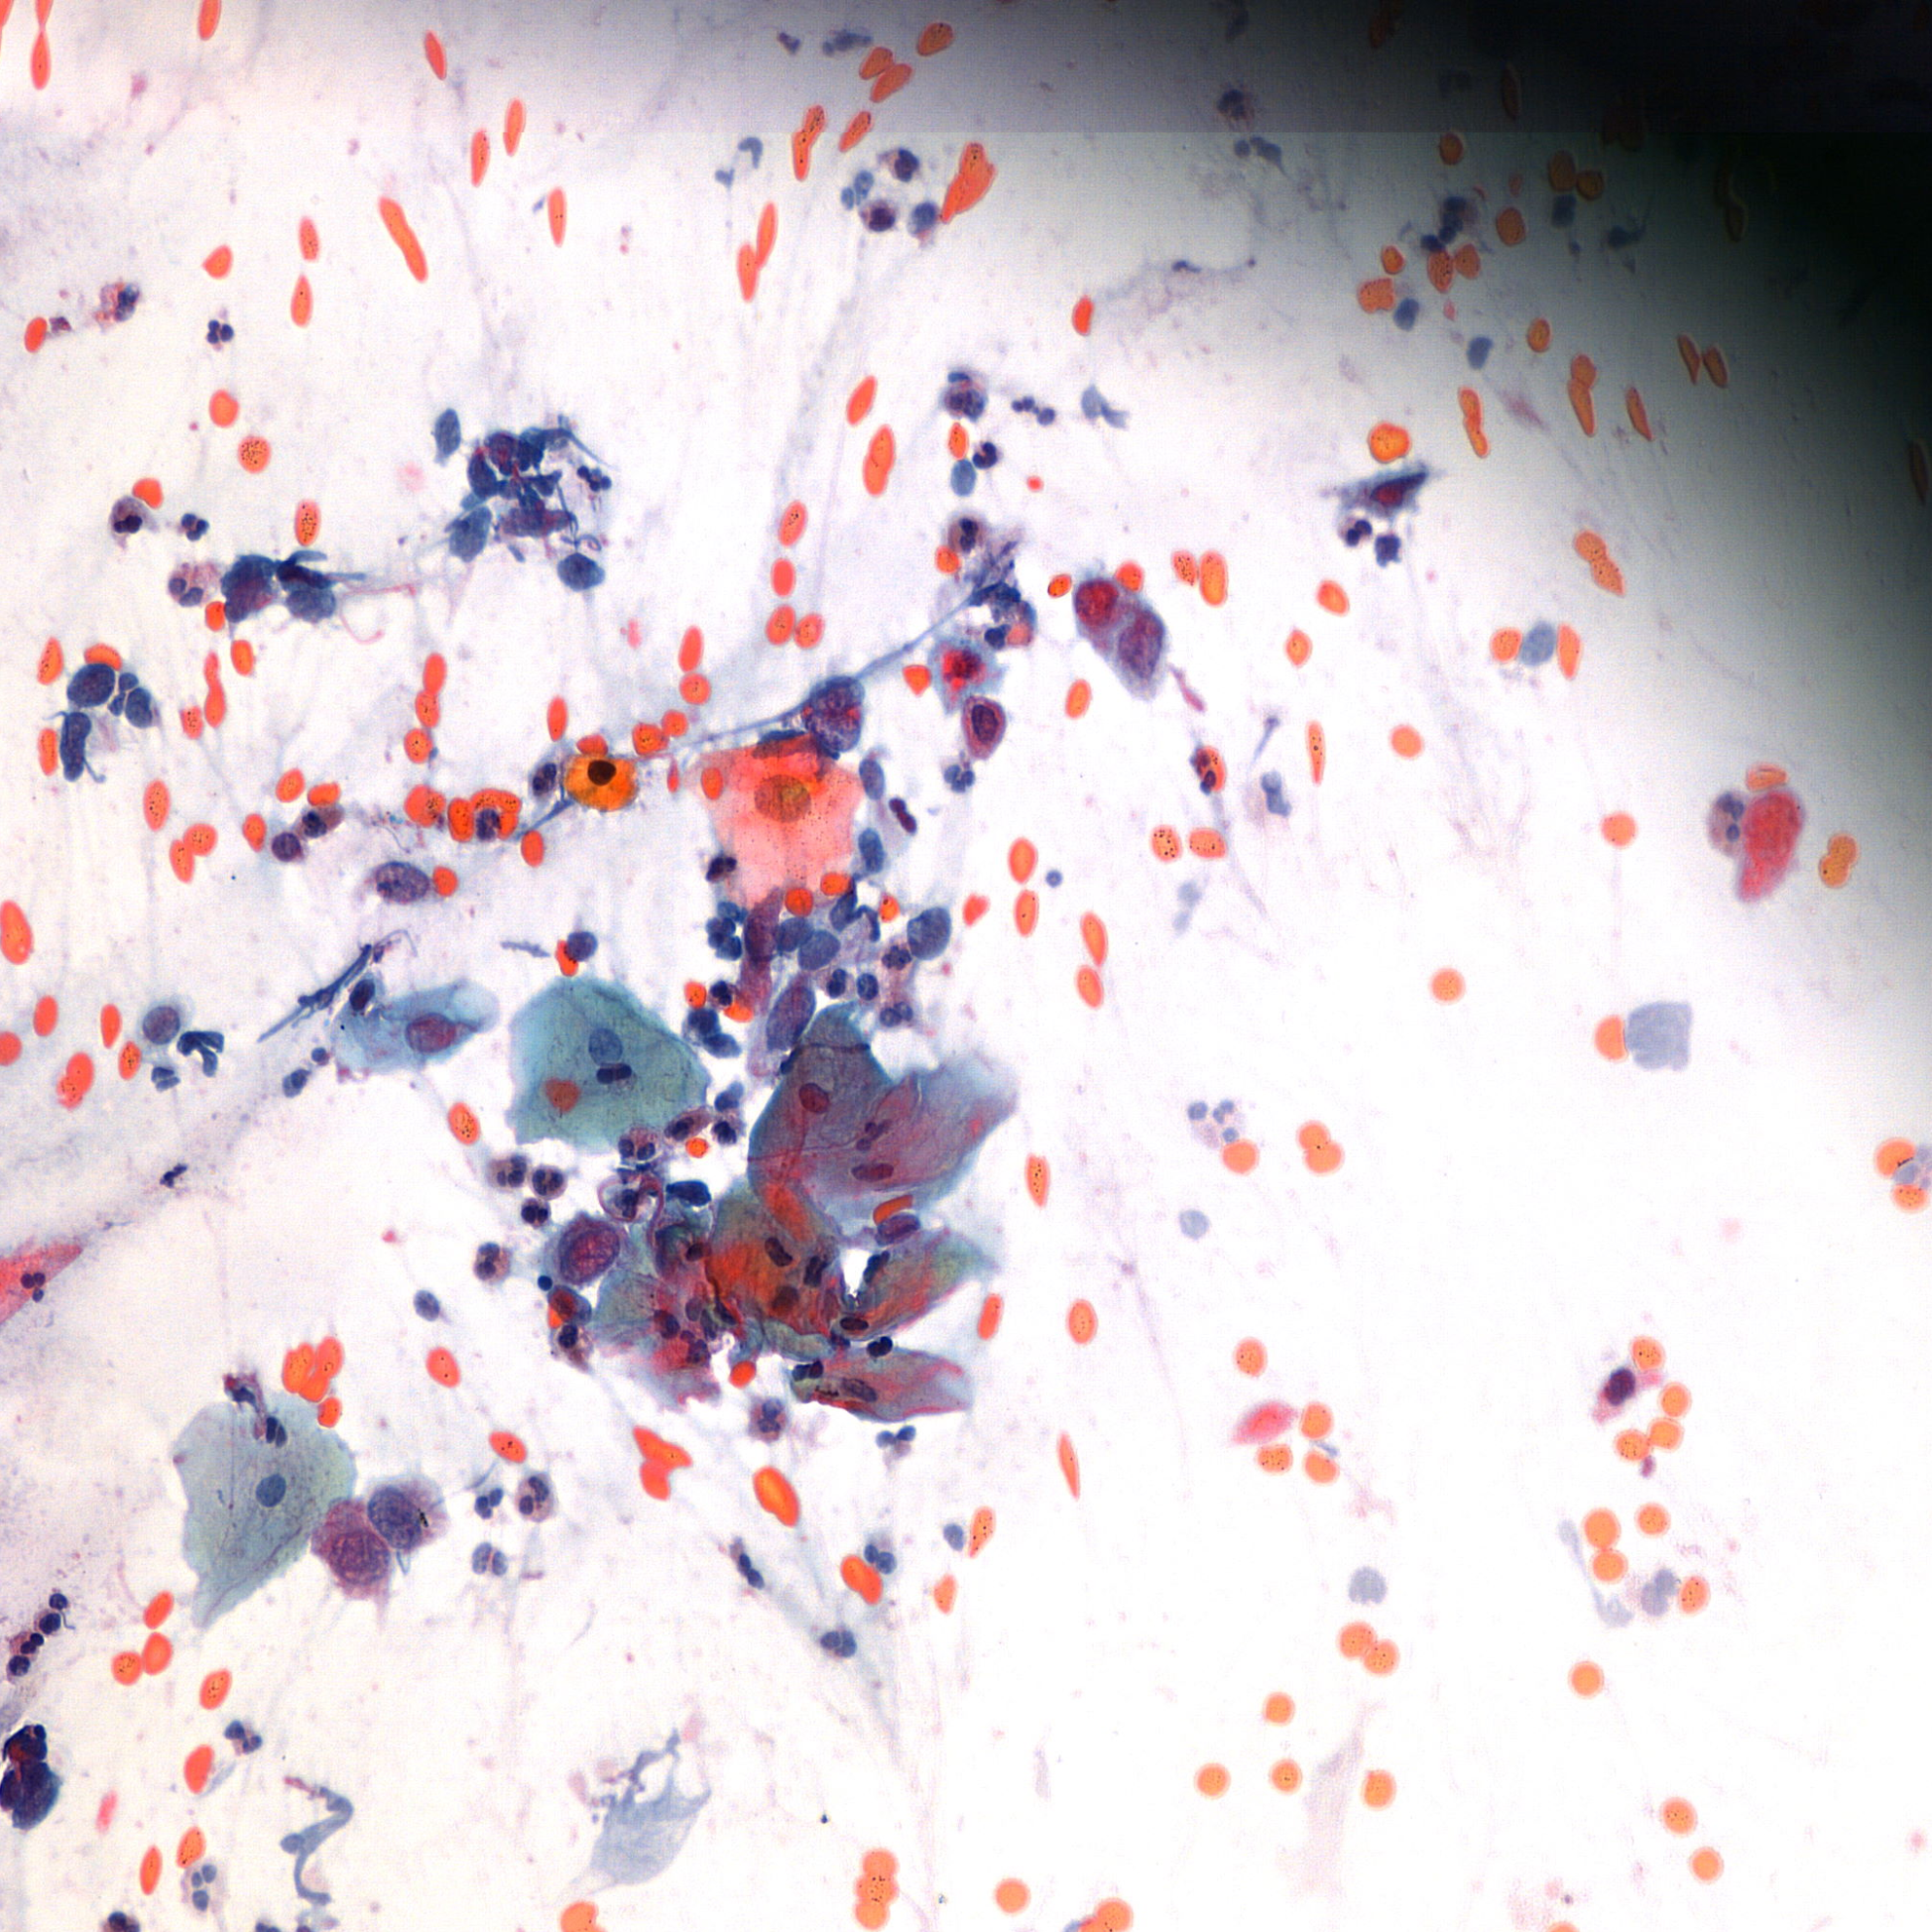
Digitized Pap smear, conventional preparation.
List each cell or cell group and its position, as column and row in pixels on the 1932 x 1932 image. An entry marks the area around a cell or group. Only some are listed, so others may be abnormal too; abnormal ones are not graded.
1. Abnormal epithelial cells: column 790, row 824
2. Normal, NILM: column 921, row 1170
3. Abnormal epithelial cells: column 606, row 1245
4. Normal, NILM: column 929, row 1379